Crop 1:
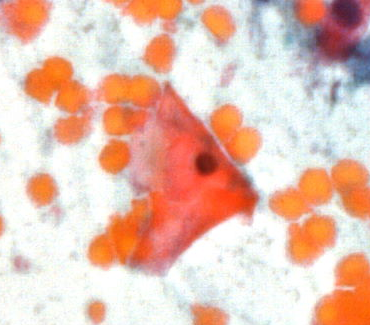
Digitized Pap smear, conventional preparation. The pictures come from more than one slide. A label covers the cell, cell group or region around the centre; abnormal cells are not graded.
Normal cells (NILM).
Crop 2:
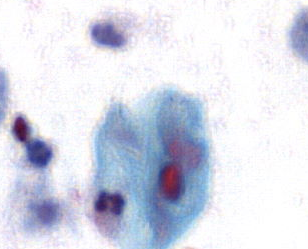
Interpretation: unsuitable for assessment.
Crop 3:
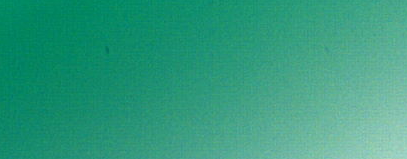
Read as unsuitable for assessment.